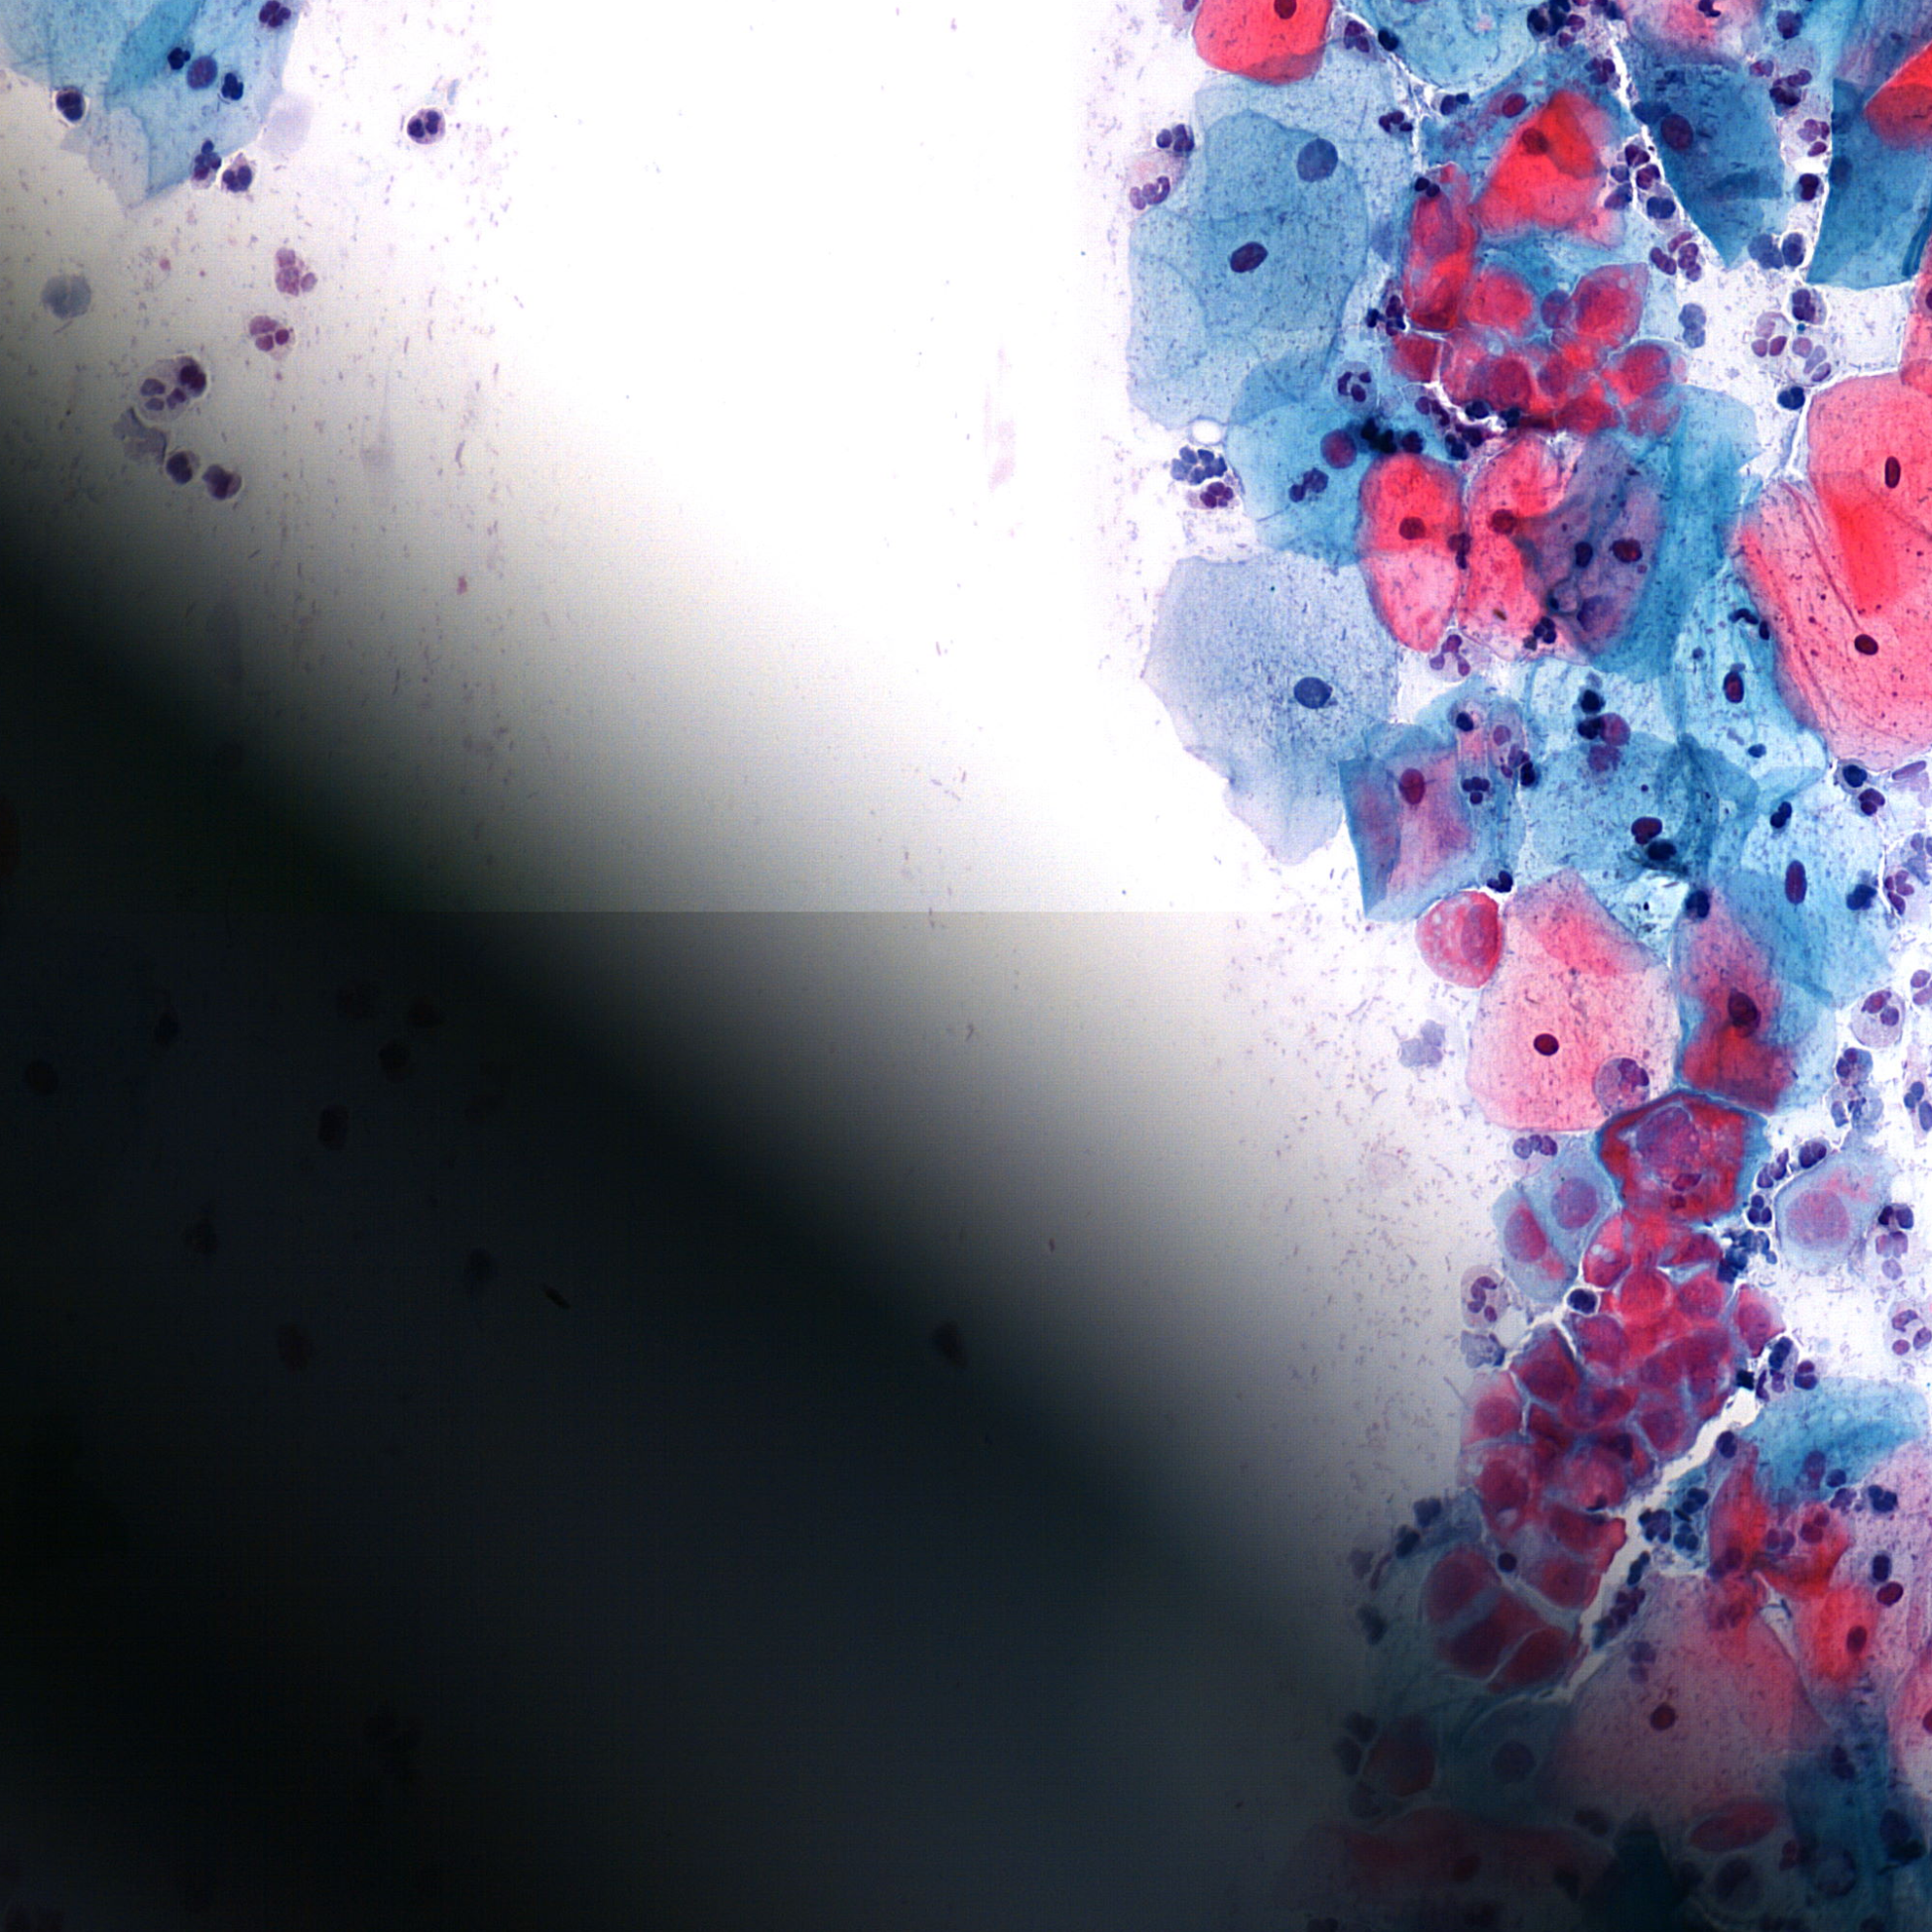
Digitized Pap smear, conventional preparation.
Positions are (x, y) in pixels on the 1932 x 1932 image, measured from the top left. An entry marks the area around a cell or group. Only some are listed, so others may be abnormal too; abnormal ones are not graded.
1. Negative for intraepithelial lesion or malignancy (NILM): (185, 112)
2. Negative for intraepithelial lesion or malignancy (NILM): (1247, 278)
3. Negative for intraepithelial lesion or malignancy (NILM): (1872, 502)